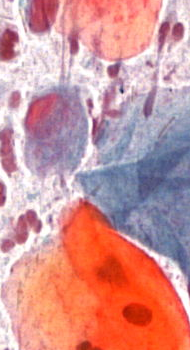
Cervical cytology (conventional smear), Papanicolaou stain.
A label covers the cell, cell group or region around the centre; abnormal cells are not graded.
Seen here: no epithelial abnormality (NILM).